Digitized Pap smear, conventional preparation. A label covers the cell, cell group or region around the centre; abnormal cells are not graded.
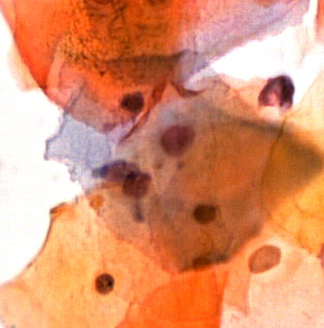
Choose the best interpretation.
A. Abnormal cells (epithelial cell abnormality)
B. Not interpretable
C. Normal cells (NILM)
C. Normal cells (NILM)